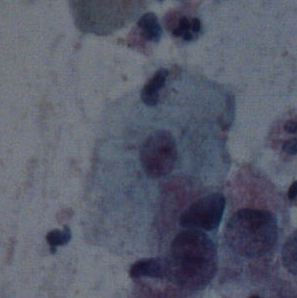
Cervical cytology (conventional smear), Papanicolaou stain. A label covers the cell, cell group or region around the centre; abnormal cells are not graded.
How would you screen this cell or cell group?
Interpretation: normal cells (NILM).